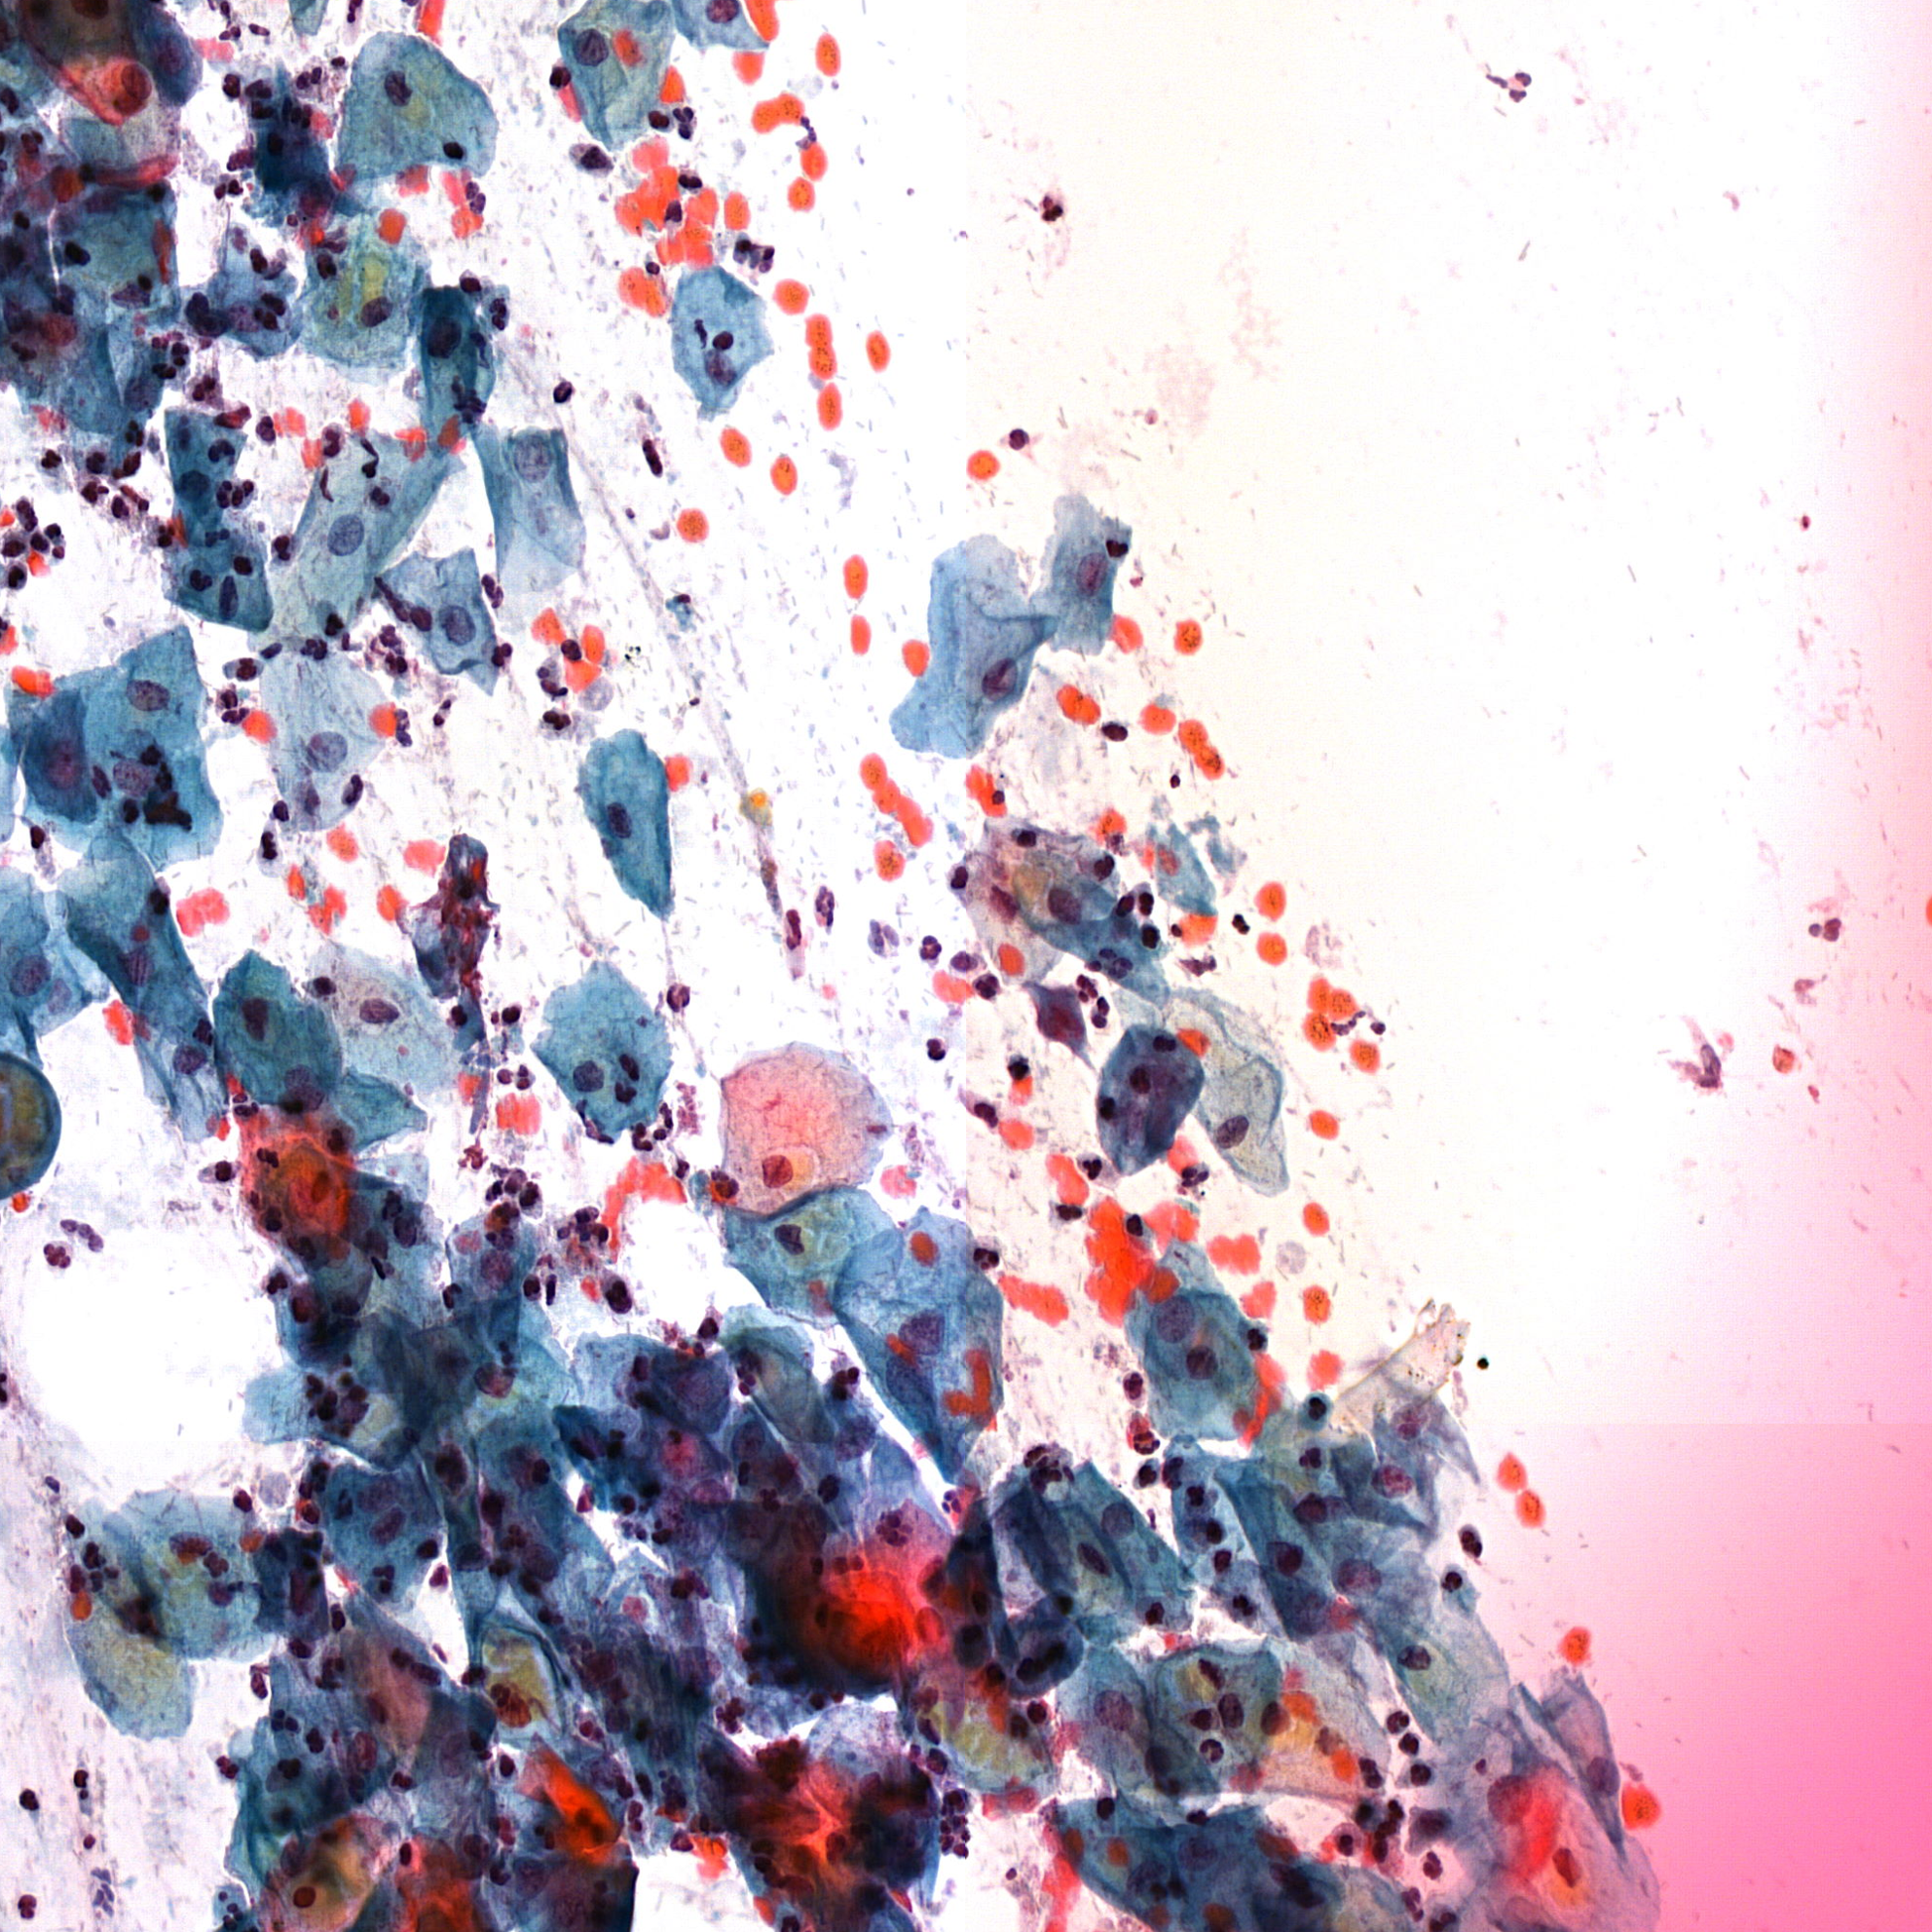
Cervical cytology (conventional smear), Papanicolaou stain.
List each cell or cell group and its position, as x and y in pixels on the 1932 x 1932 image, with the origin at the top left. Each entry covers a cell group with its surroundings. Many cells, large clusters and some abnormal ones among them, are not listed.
Abnormal cells (epithelial cell abnormality): x=863, y=1245
Normal, NILM: x=718, y=339; x=538, y=510; x=631, y=823; x=1046, y=894; x=607, y=1051; x=1197, y=1353; x=1097, y=1547; x=192, y=1616; x=1183, y=1719